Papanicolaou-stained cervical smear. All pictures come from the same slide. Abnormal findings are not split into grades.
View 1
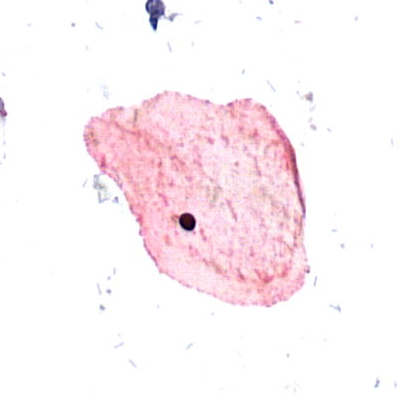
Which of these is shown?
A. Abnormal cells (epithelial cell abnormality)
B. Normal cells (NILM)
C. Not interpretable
B. Normal cells (NILM)
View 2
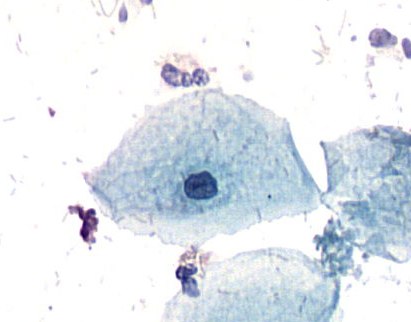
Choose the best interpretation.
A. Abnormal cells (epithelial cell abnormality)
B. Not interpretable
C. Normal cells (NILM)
C. Normal cells (NILM)